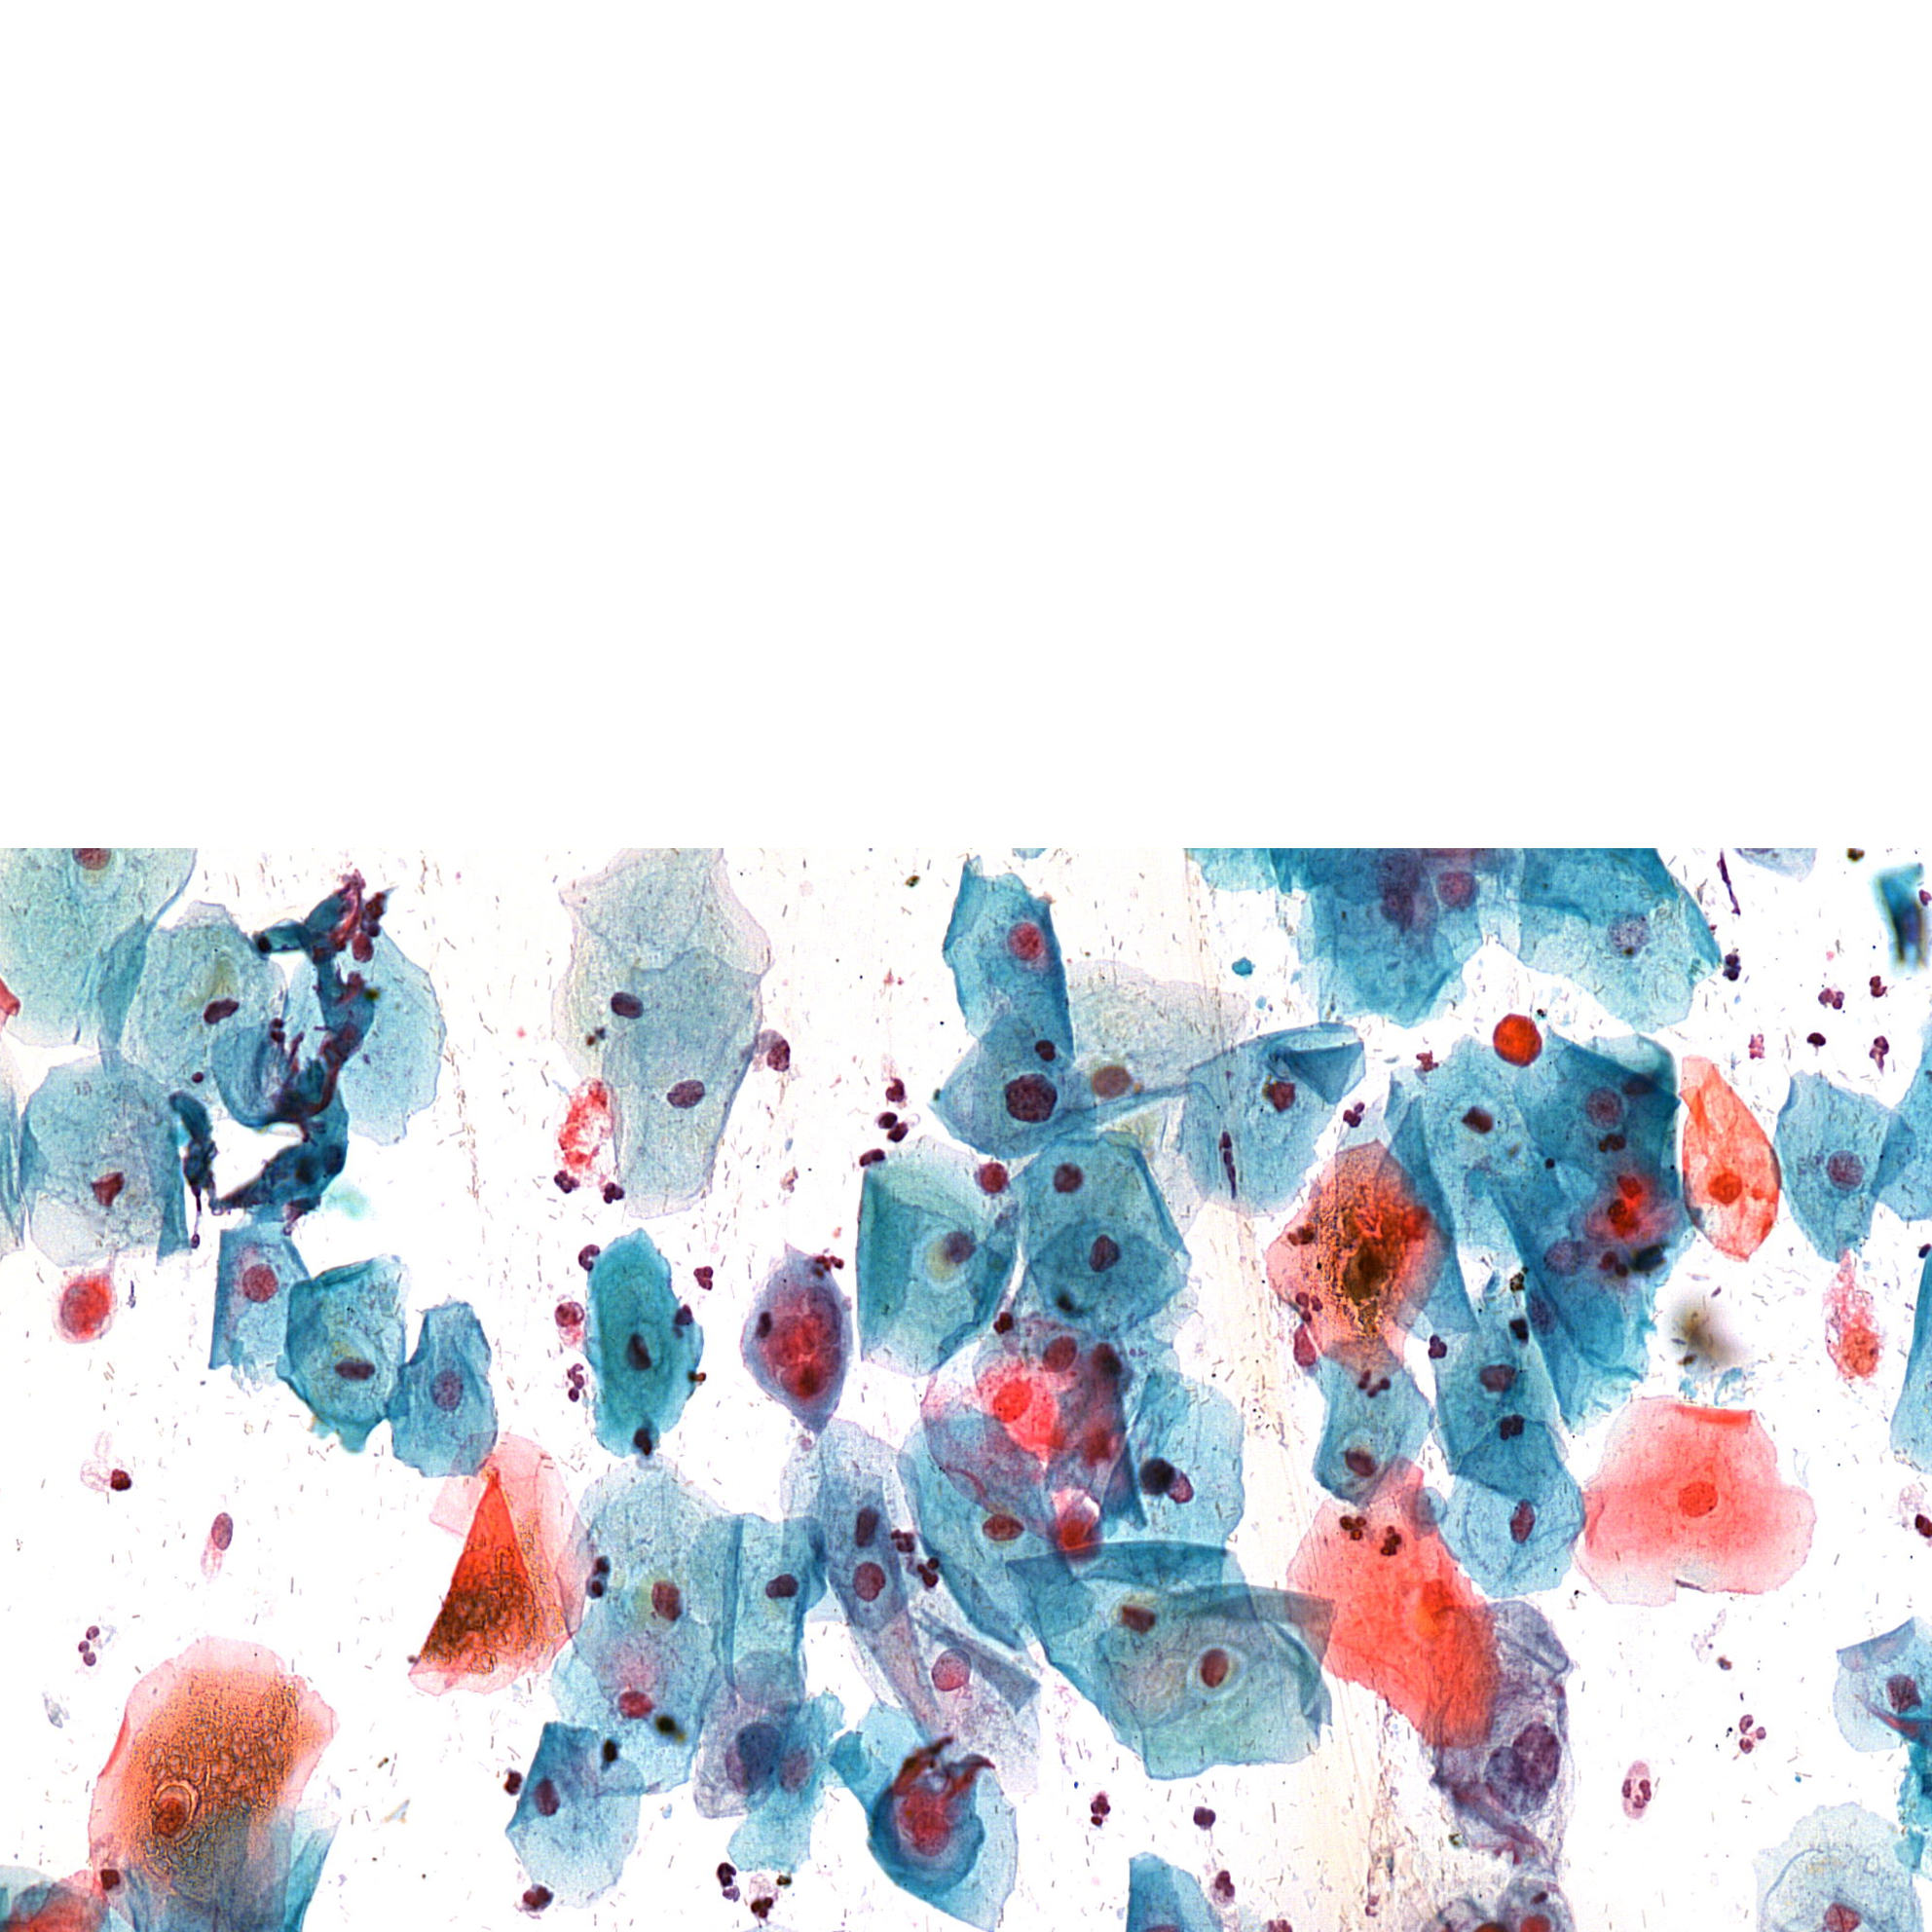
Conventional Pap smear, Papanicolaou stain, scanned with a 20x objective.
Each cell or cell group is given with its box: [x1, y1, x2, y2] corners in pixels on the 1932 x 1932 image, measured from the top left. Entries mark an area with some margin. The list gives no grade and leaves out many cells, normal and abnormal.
Epithelial cell abnormality at [655, 1193, 934, 1509]